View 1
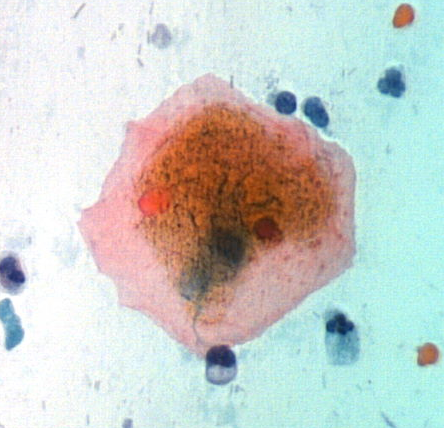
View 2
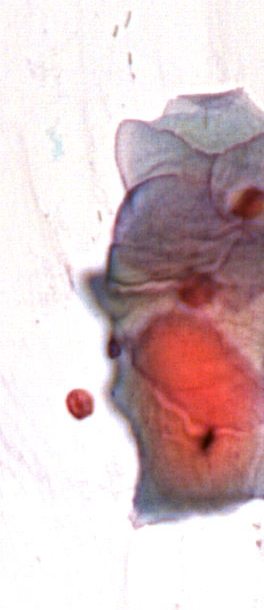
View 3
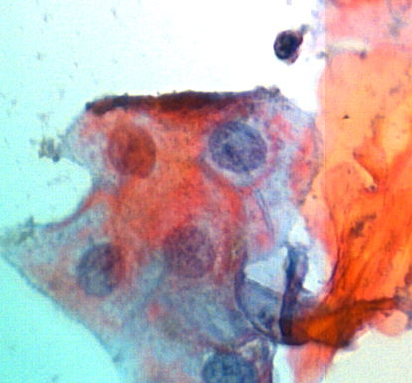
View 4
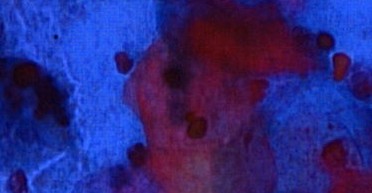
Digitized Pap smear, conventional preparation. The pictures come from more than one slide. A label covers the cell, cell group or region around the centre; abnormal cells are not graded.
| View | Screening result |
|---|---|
| 1 | not suitable for evaluation |
| 2 | normal, NILM |
| 3 | abnormal epithelial cells |
| 4 | not suitable for evaluation |